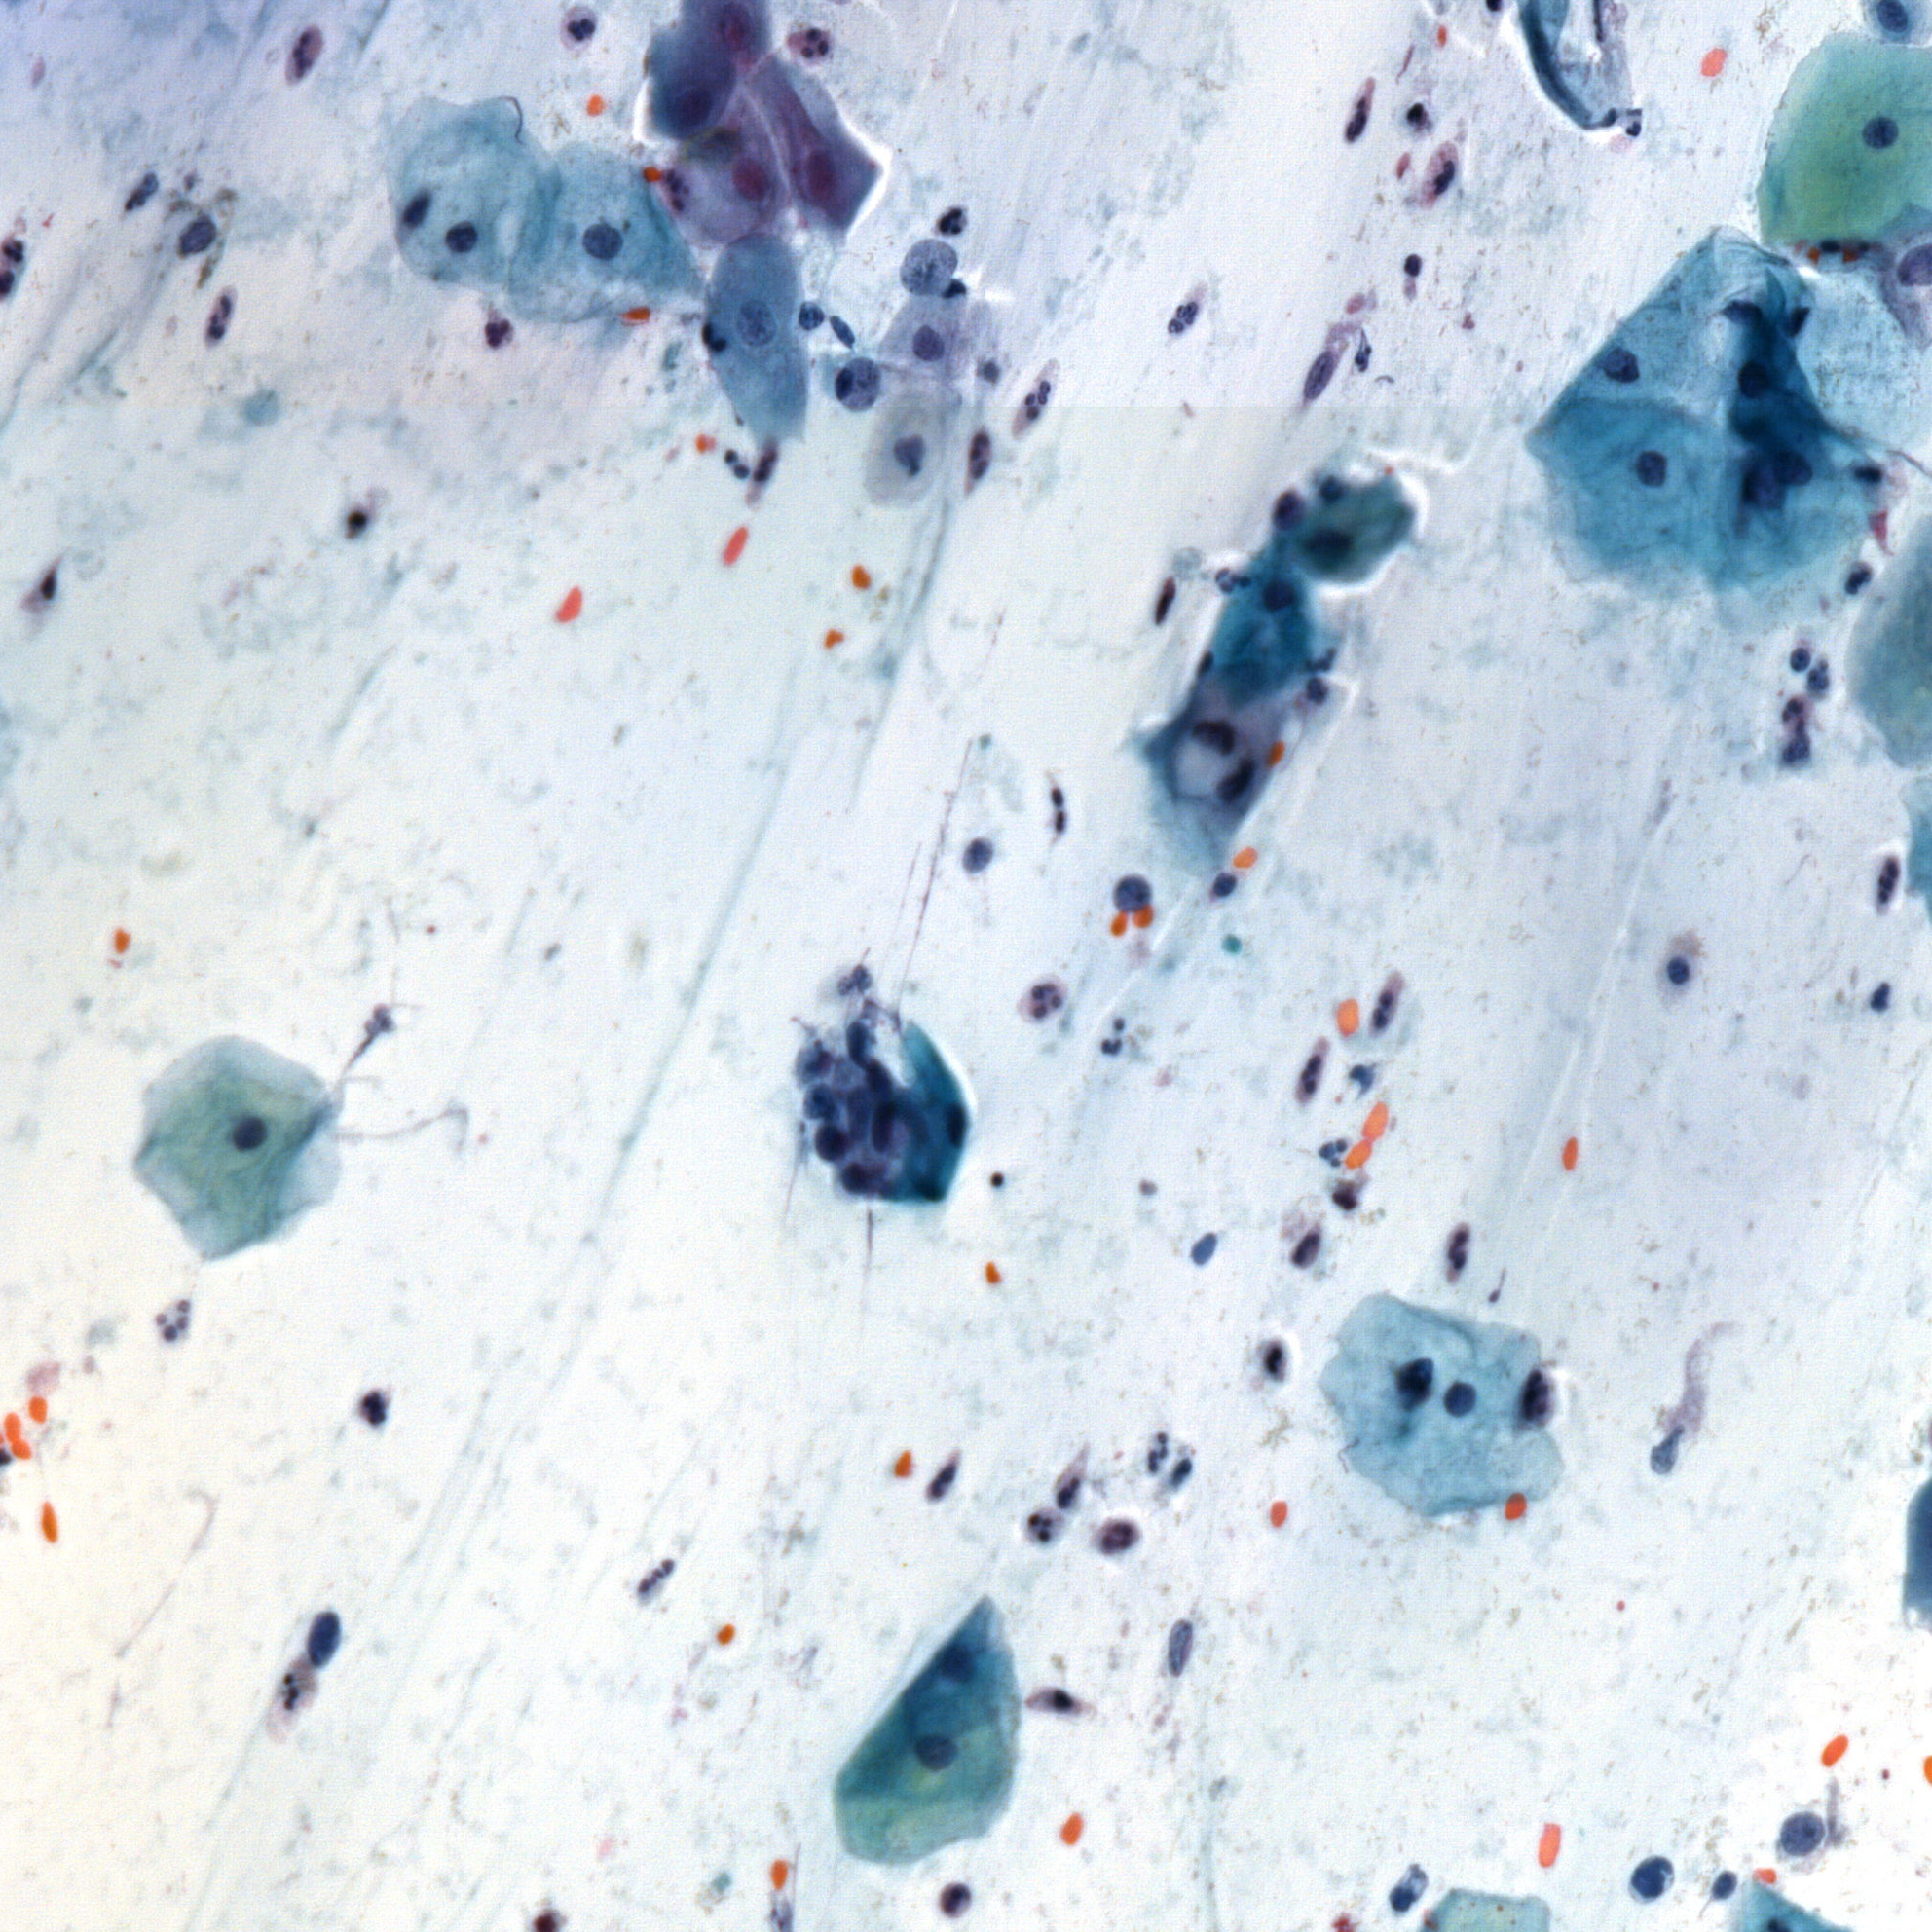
Papanicolaou-stained cervical smear.
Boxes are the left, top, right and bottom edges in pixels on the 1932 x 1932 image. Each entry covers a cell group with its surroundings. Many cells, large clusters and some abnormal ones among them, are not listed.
Normal cells (NILM) at left=47, top=942, right=426, bottom=1350